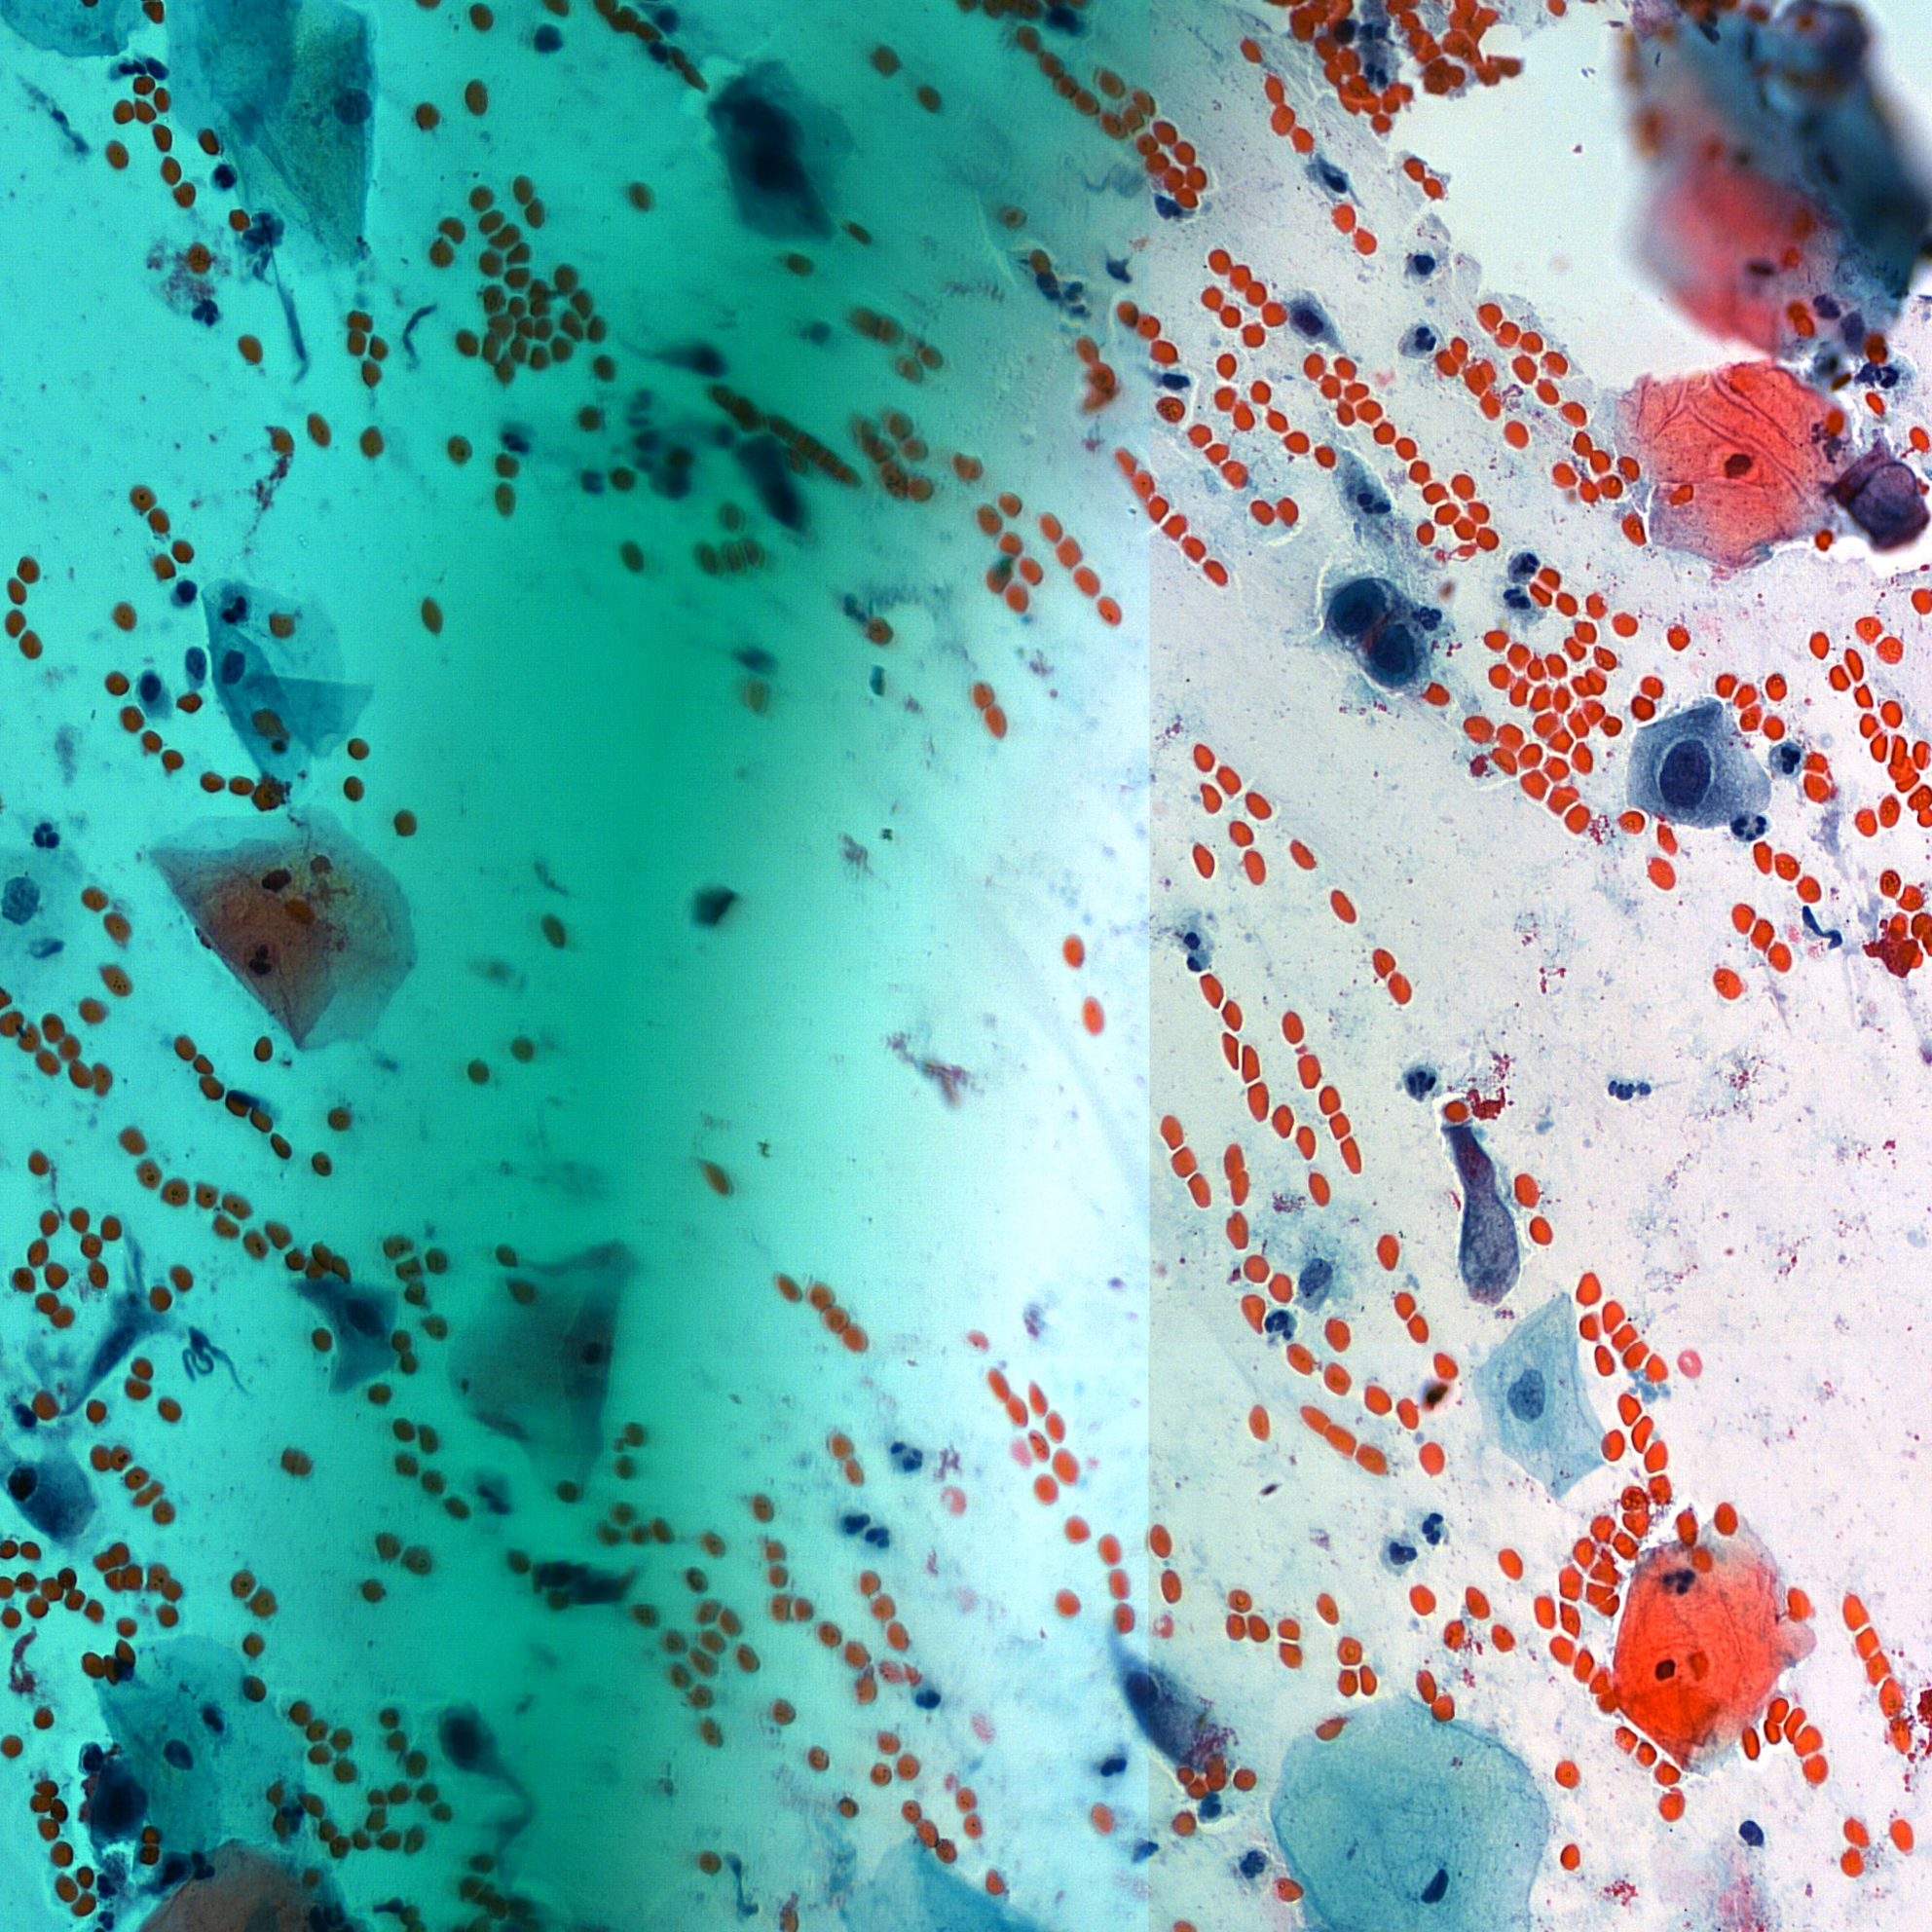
Cervical cytology (conventional smear), Papanicolaou stain.
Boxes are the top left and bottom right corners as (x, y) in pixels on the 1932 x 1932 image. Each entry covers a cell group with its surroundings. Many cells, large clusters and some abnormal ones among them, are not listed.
1. Epithelial cell abnormality: (1212, 391), (1538, 779)
2. Epithelial cell abnormality: (1525, 622), (1850, 914)
3. Normal, NILM: (1387, 1219), (1684, 1574)